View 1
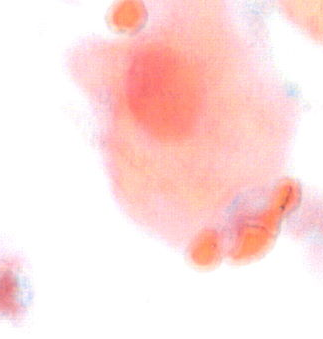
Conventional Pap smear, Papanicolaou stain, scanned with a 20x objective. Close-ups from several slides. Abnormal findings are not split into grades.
Screening result: unsuitable for assessment
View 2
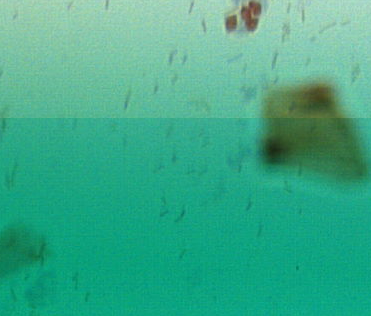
Screening result: unsuitable for assessment
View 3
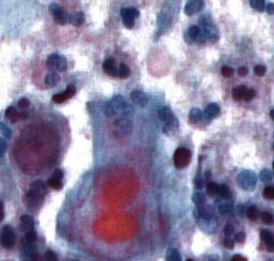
Screening result: unsuitable for assessment